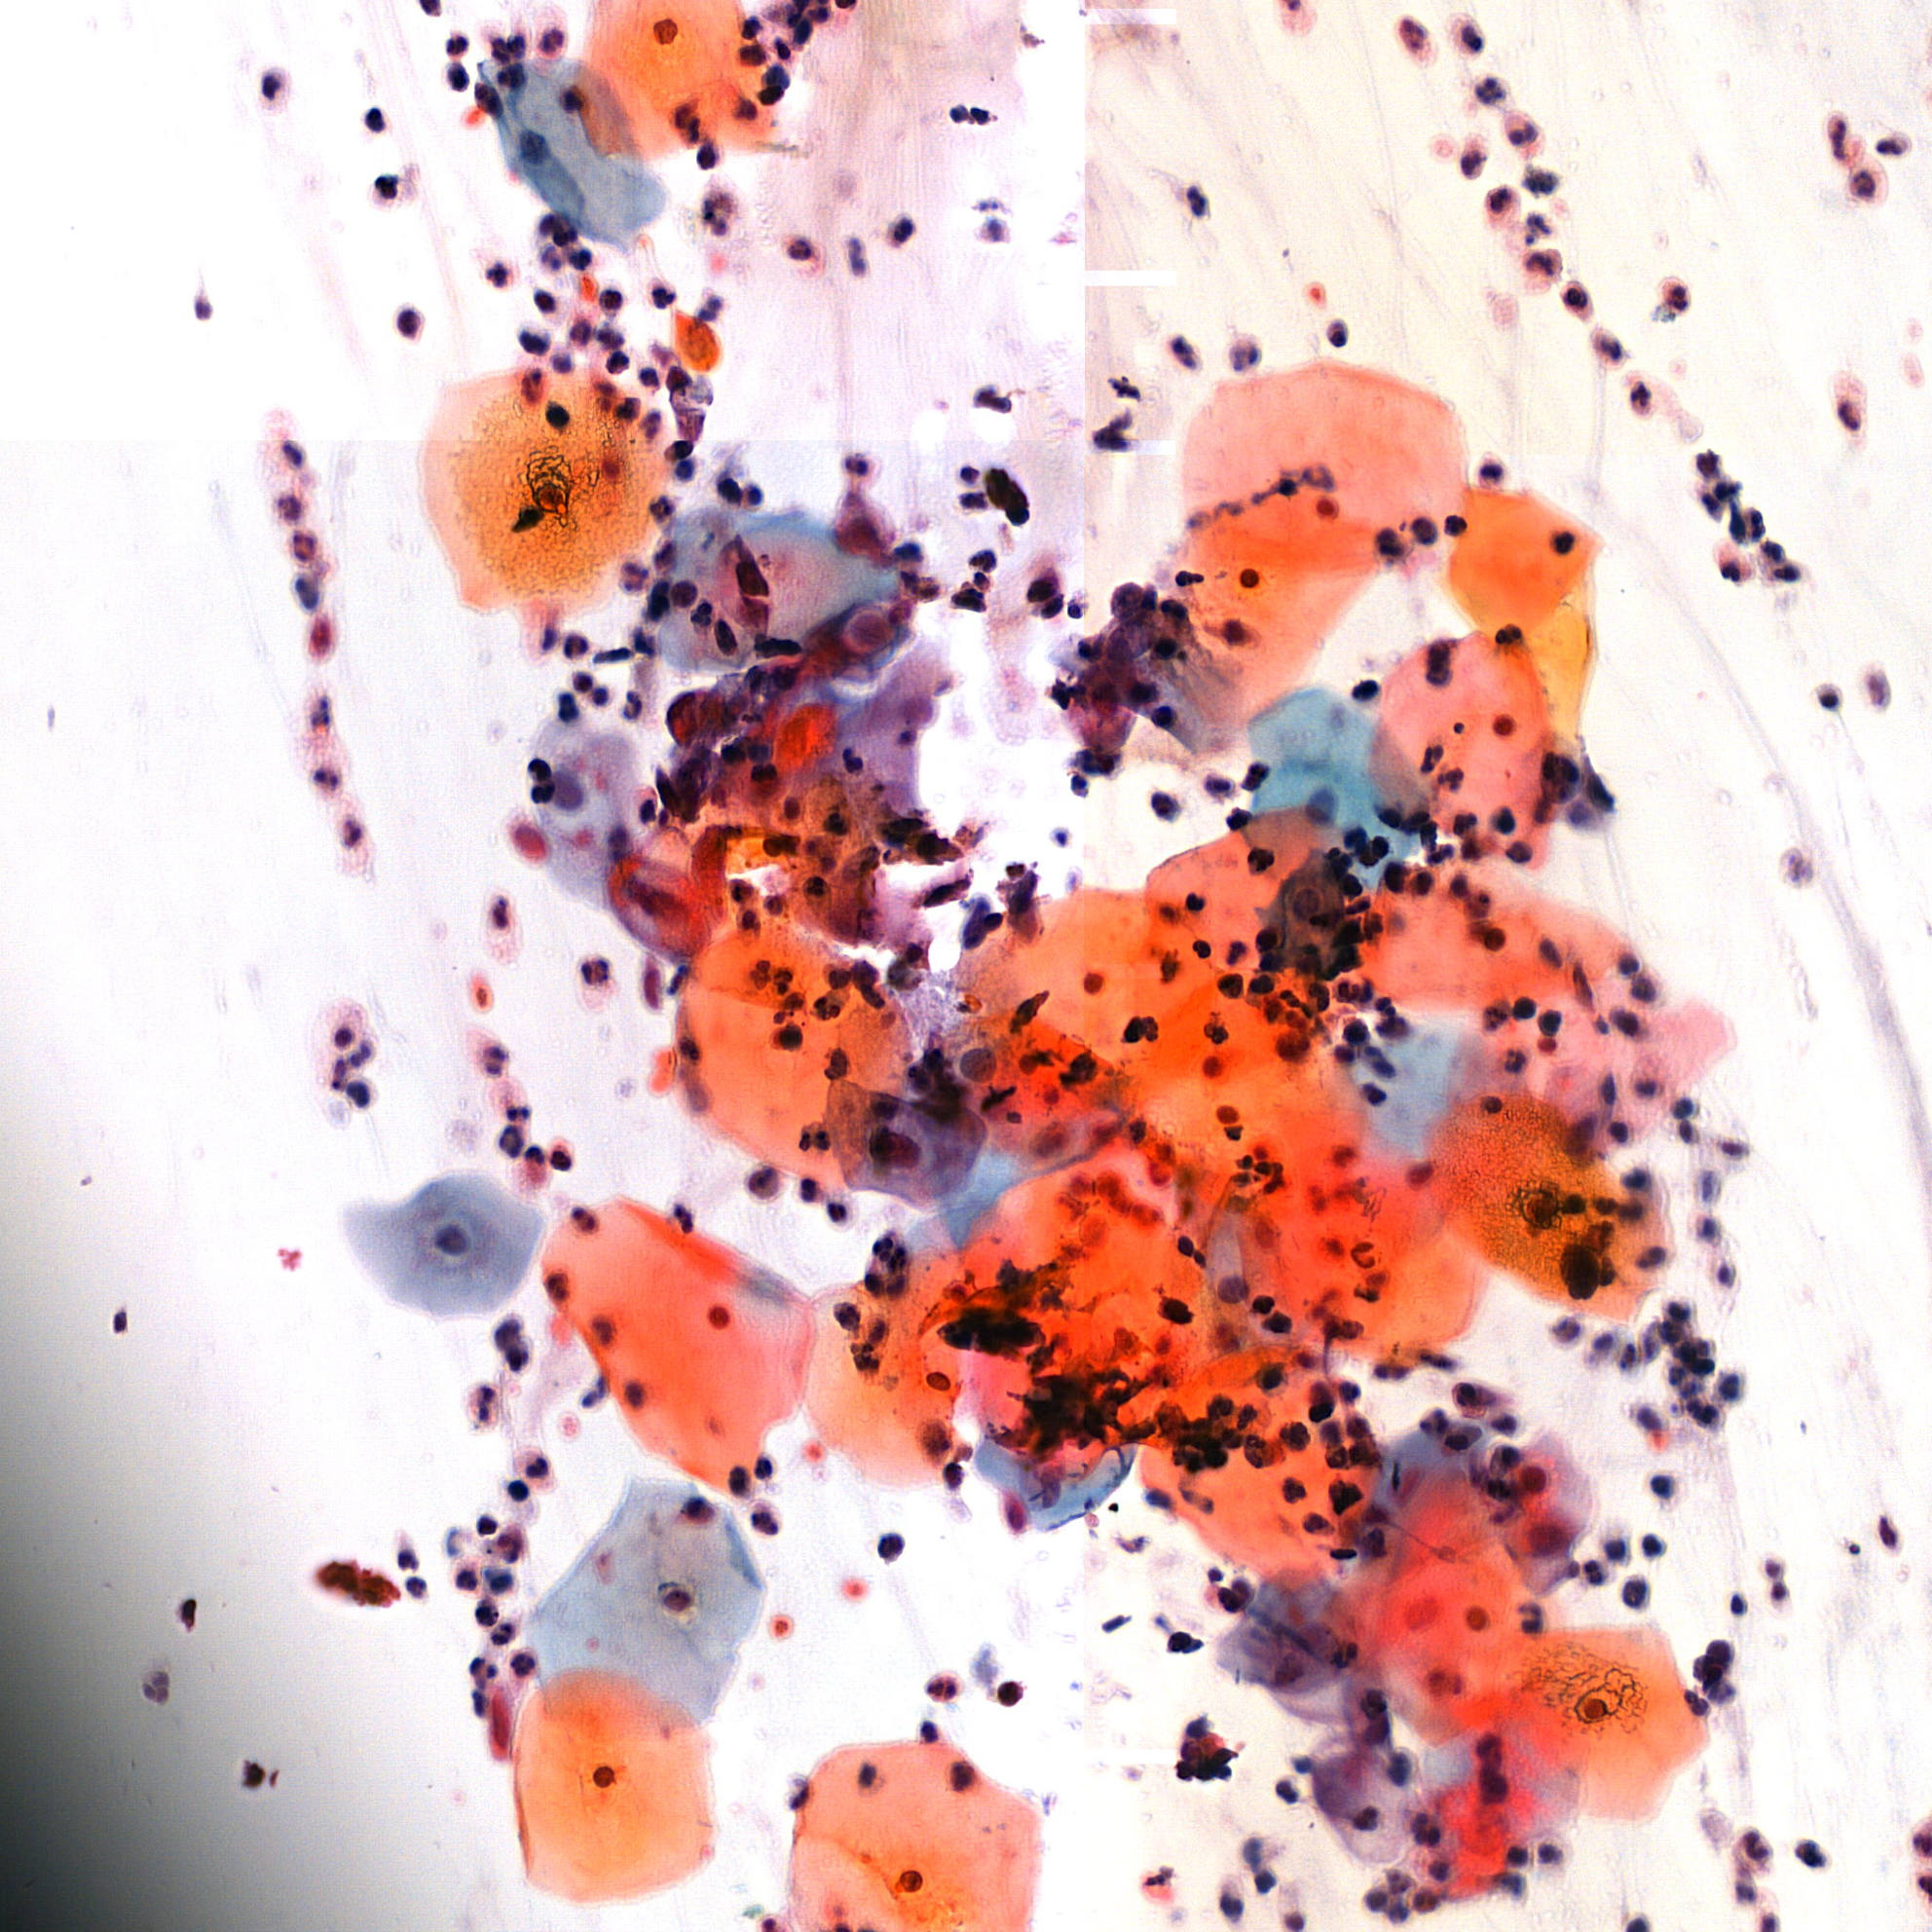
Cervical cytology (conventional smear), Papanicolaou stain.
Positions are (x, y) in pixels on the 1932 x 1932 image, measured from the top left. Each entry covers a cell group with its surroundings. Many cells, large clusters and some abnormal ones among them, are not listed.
1. Normal cells (NILM): (1324, 463)
2. Normal cells (NILM): (534, 482)
3. Abnormal cells (epithelial cell abnormality): (732, 579)
4. Normal cells (NILM): (1235, 673)
5. Normal cells (NILM): (671, 1354)
6. Normal cells (NILM): (592, 1752)
7. Normal cells (NILM): (917, 1824)